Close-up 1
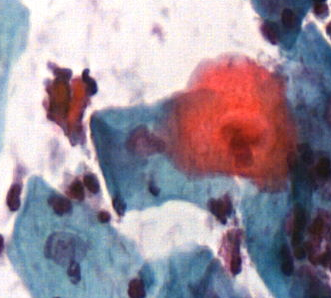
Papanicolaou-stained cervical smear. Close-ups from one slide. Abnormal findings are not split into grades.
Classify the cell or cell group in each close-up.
Classified as normal, NILM.
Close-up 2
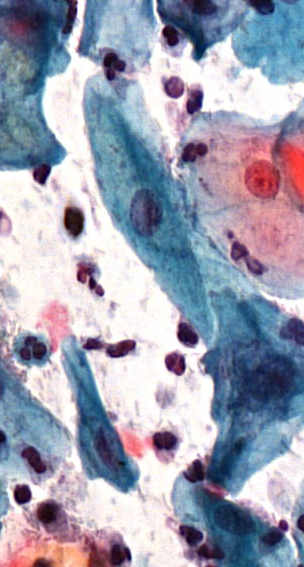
Classified as epithelial cell abnormality.
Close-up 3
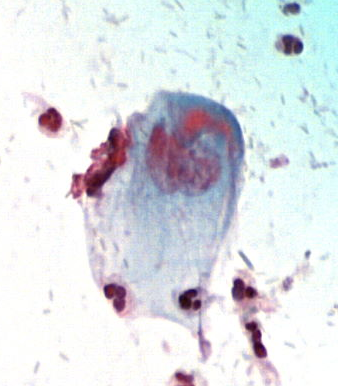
Seen here: epithelial cell abnormality.
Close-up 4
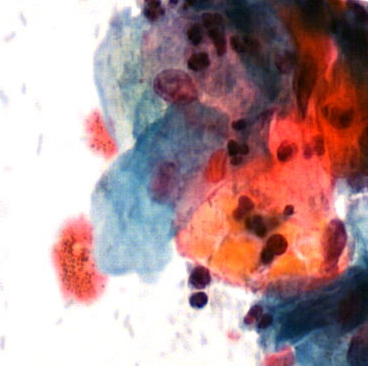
Interpretation: epithelial cell abnormality.
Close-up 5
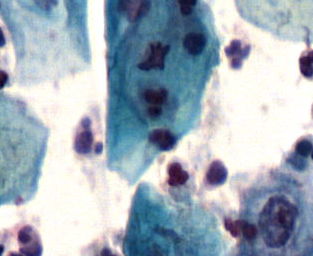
Classified as normal, NILM.